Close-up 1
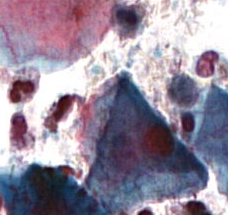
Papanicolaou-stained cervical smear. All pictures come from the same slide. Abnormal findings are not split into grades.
Read as no epithelial abnormality (NILM).
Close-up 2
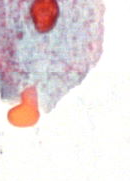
Read as unsuitable for assessment.
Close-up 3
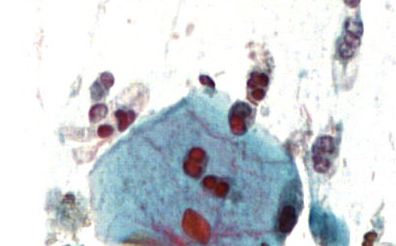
Classified as no epithelial abnormality (NILM).
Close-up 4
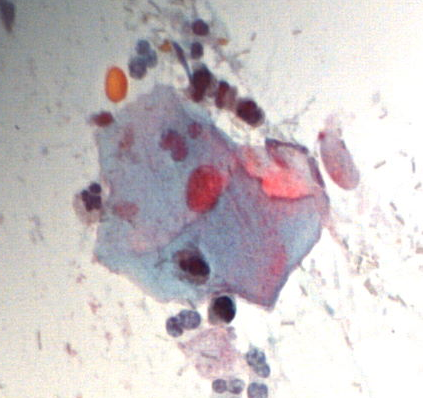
Classified as no epithelial abnormality (NILM).
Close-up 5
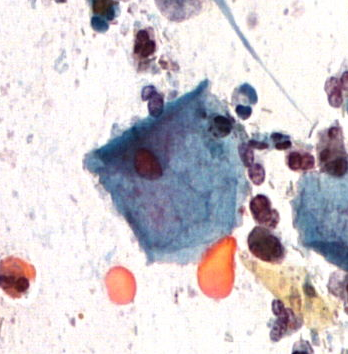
Interpretation: no epithelial abnormality (NILM).
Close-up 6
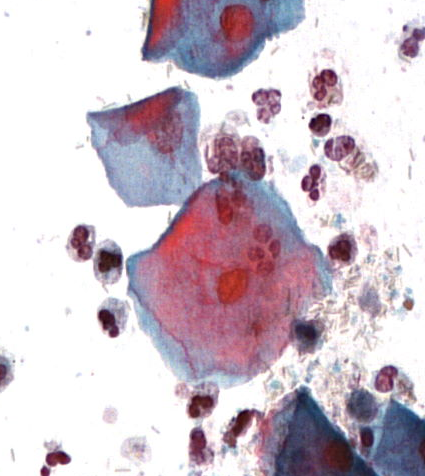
Read as no epithelial abnormality (NILM).